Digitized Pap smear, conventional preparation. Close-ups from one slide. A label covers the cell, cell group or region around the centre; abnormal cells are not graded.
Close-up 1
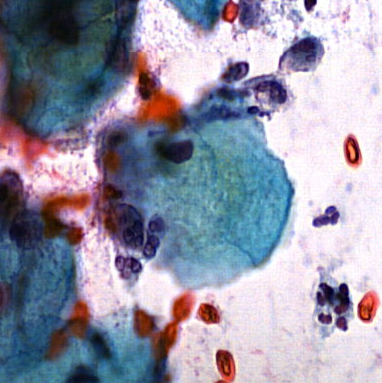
Normal cells (NILM).
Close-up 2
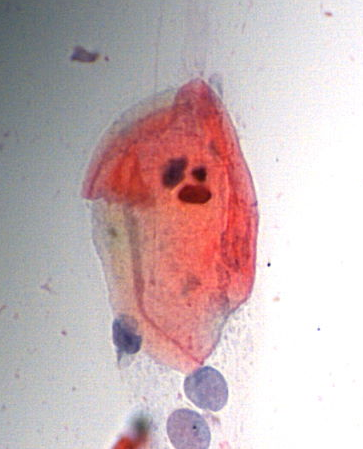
Normal cells (NILM).
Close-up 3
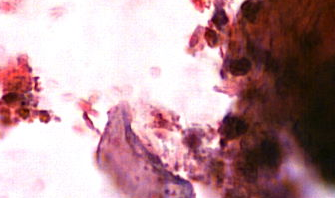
Not suitable for evaluation.
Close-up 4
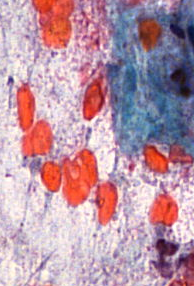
Classified as not suitable for evaluation.